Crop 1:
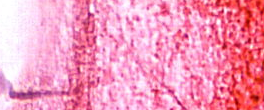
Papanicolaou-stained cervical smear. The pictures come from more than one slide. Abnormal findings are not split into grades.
Interpretation: not suitable for evaluation.
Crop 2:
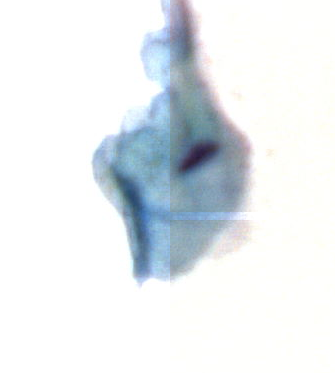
Not suitable for evaluation.